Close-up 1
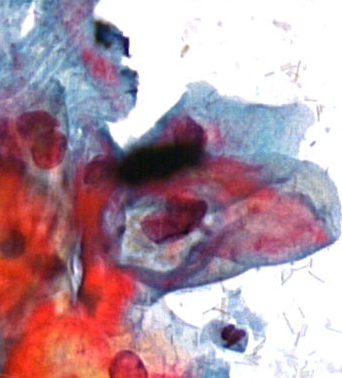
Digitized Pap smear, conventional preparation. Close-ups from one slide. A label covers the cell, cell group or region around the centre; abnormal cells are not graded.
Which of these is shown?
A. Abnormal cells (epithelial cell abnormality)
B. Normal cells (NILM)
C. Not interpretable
A. Abnormal cells (epithelial cell abnormality)
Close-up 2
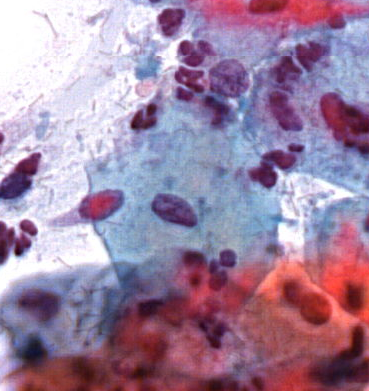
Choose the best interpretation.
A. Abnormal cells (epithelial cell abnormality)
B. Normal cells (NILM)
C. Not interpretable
B. Normal cells (NILM)
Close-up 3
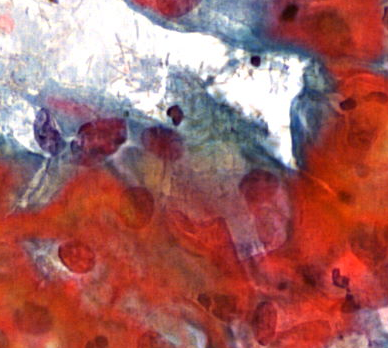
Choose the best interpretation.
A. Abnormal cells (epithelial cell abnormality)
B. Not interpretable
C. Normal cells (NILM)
C. Normal cells (NILM)